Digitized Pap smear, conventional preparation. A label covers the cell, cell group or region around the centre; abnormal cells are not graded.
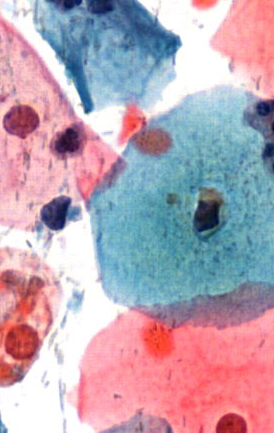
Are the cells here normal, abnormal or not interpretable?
Classified as normal cells (NILM).